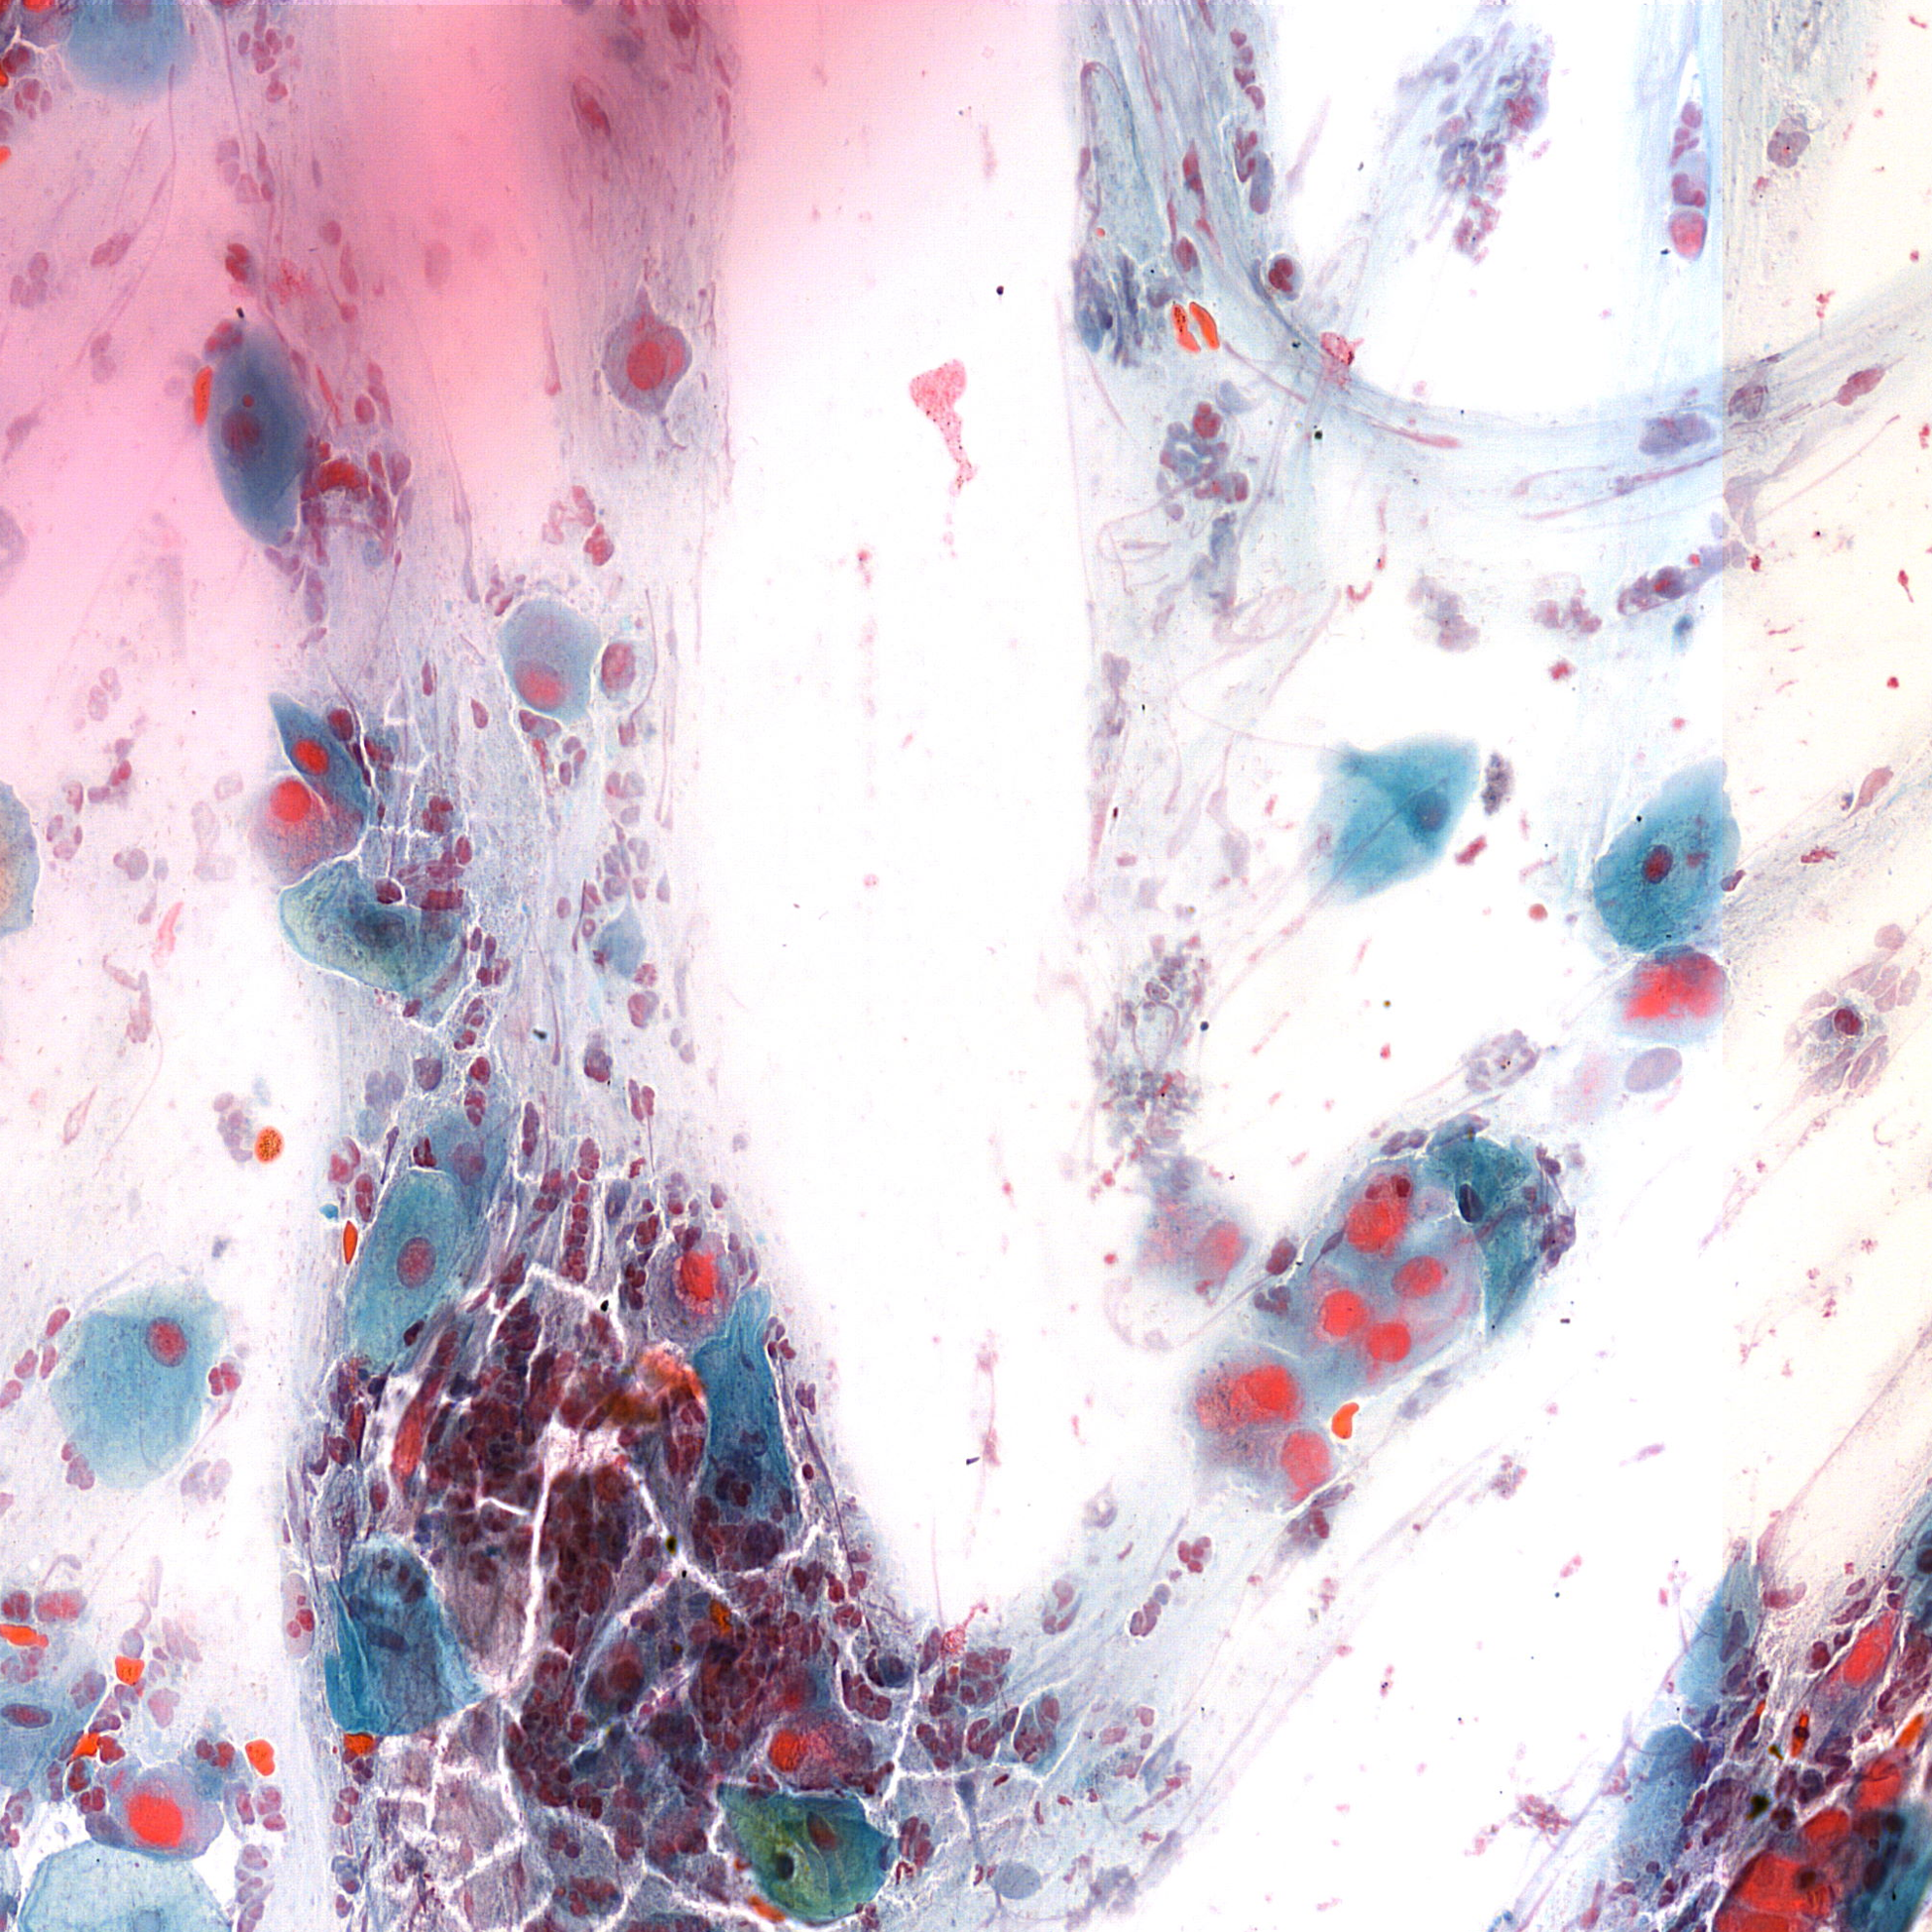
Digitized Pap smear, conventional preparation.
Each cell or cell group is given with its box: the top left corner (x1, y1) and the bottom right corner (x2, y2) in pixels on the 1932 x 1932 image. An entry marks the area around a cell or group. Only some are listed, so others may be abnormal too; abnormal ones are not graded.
- x1=1501, y1=672, x2=1822, y2=1043: negative for intraepithelial lesion or malignancy (NILM)